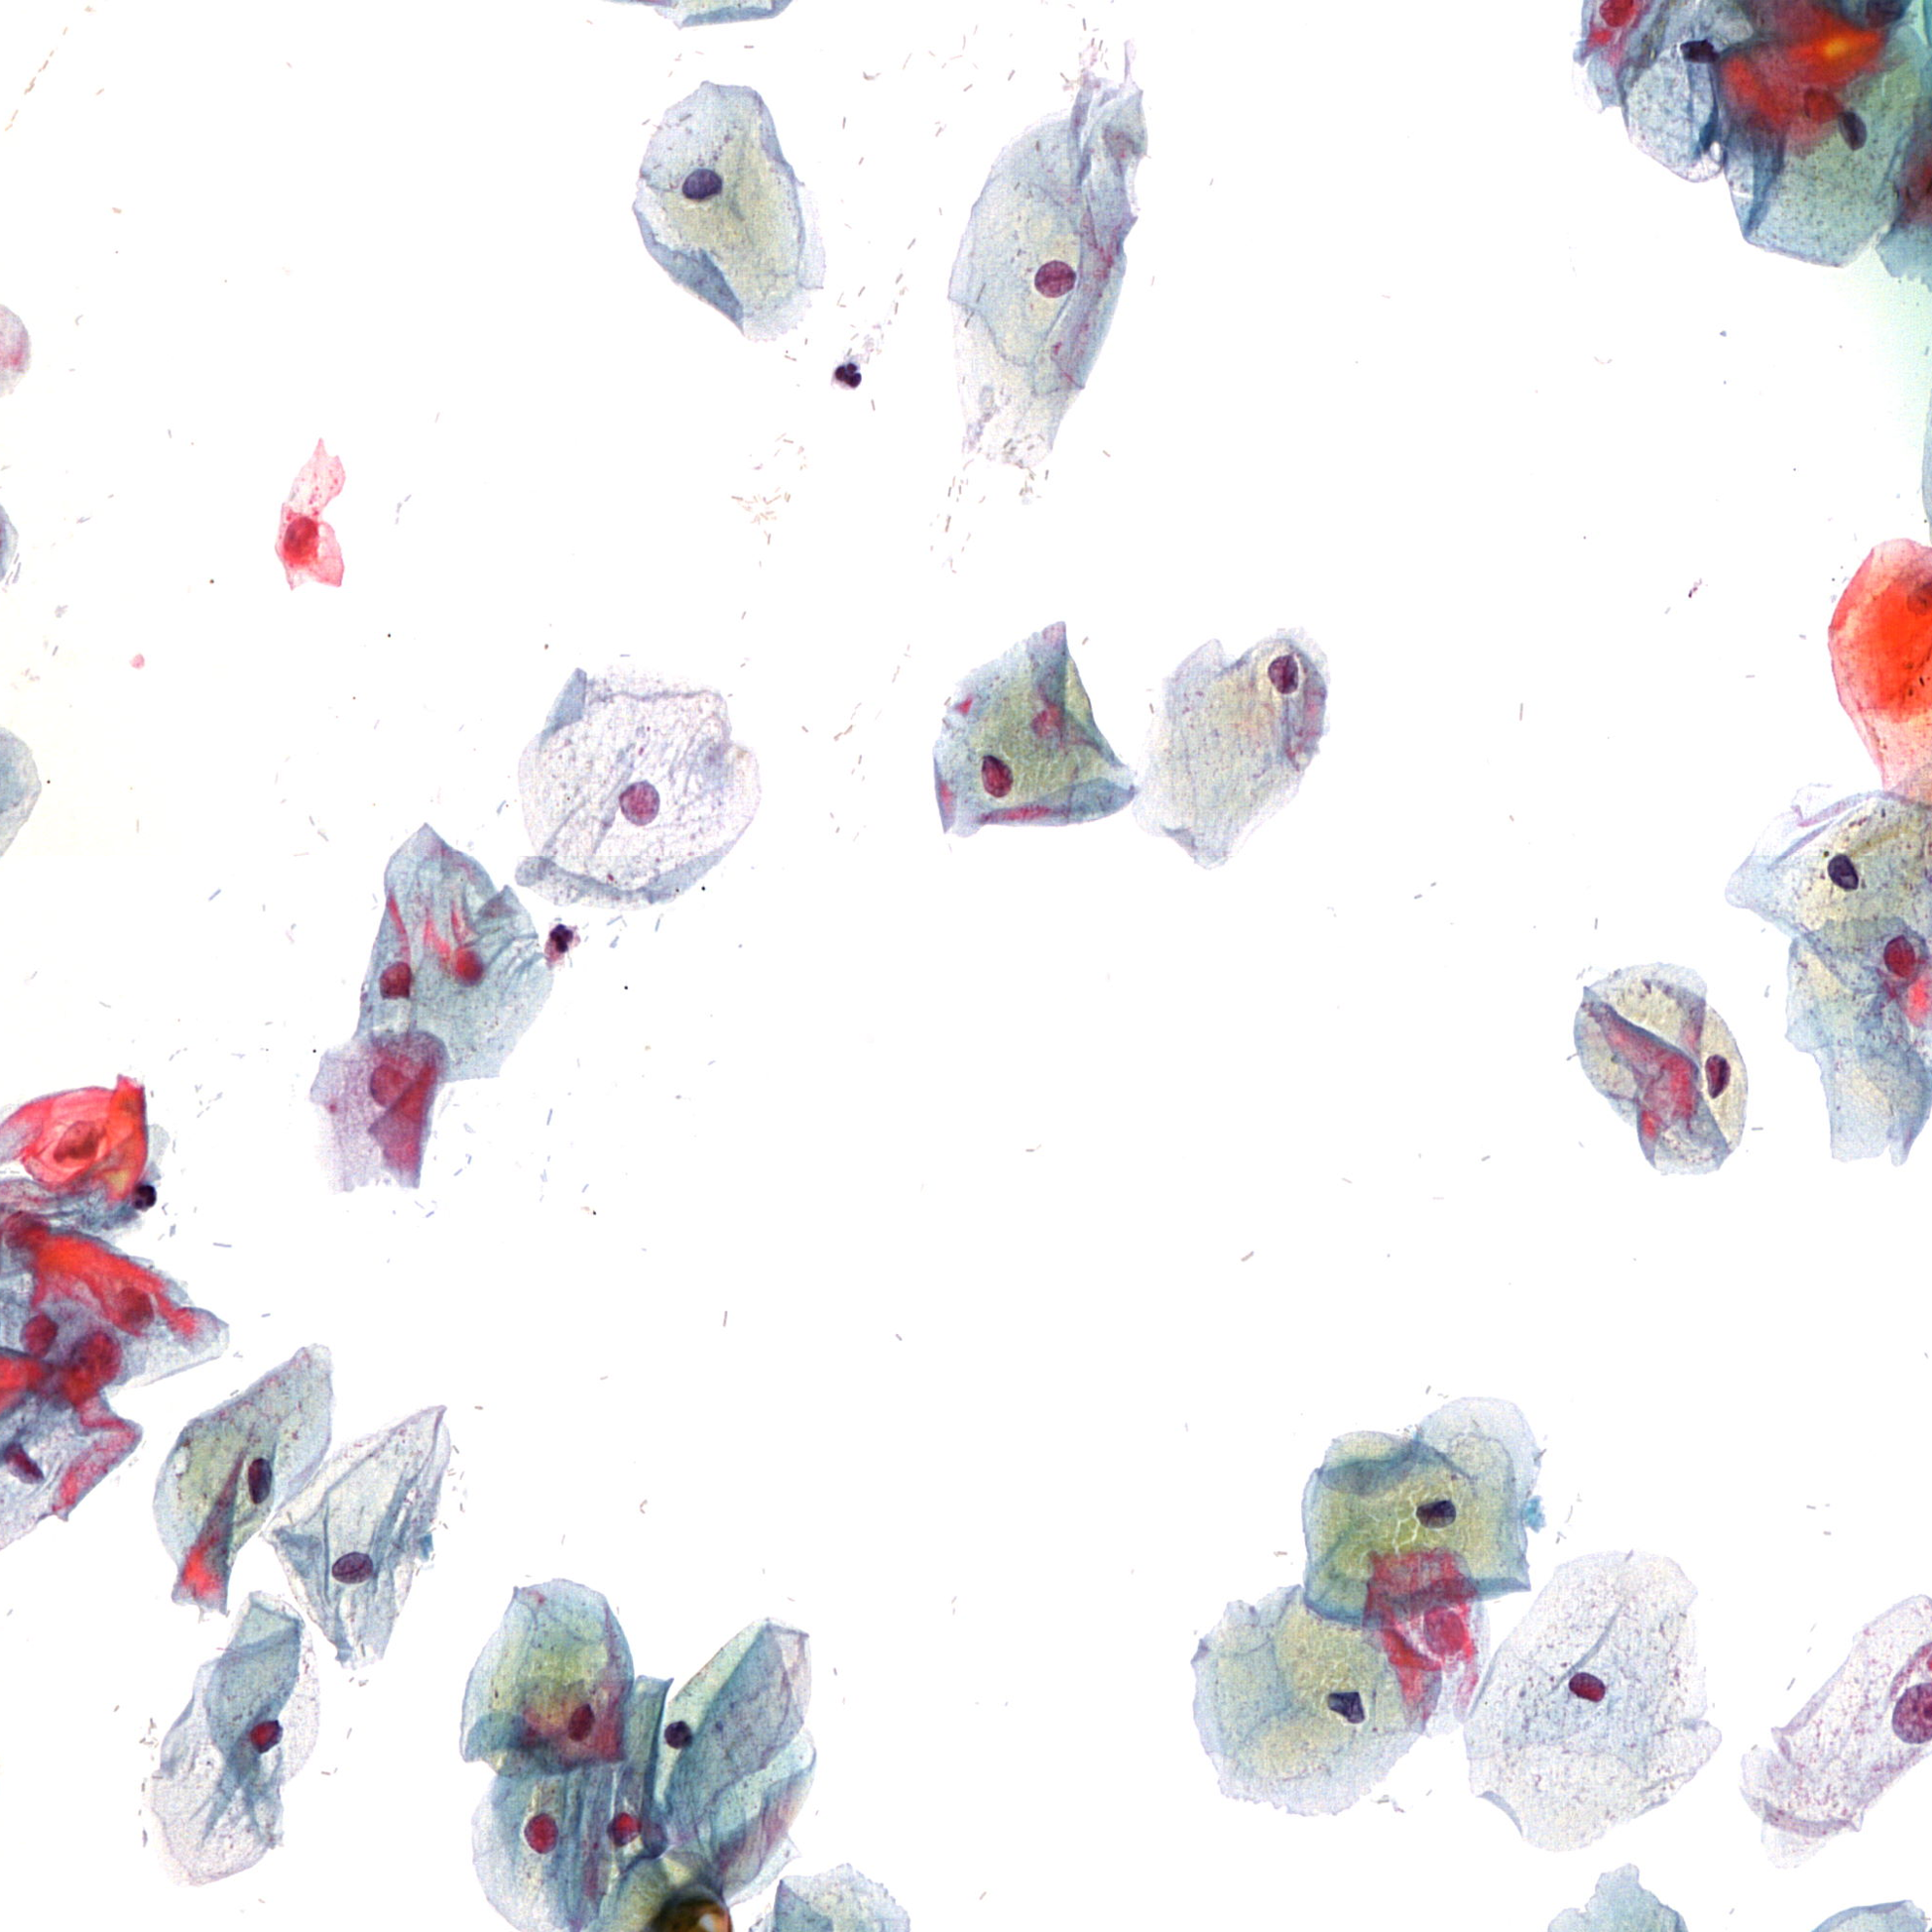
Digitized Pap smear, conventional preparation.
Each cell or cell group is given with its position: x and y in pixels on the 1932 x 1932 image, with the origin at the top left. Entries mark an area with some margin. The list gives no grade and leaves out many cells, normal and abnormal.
Abnormal epithelial cells: x=96, y=1287
Negative for intraepithelial lesion or malignancy (NILM): x=1669, y=1083; x=255, y=1672
Not interpretable: x=1882, y=681